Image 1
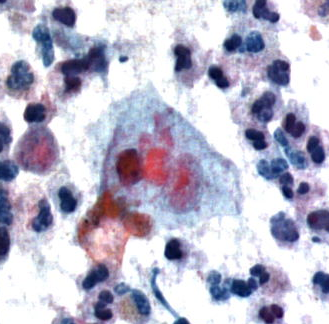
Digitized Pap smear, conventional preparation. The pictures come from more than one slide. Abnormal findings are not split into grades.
Classified as unsuitable for assessment.
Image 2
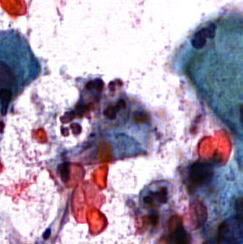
Classified as unsuitable for assessment.
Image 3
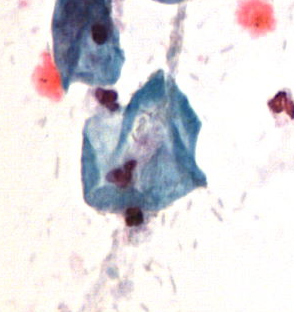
Classified as unsuitable for assessment.
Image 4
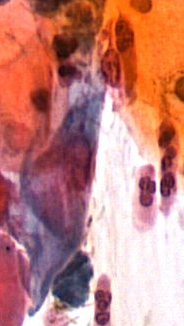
Seen here: no epithelial abnormality (NILM).
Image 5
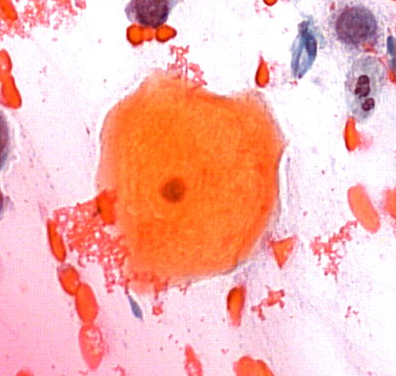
Interpretation: no epithelial abnormality (NILM).